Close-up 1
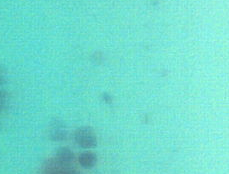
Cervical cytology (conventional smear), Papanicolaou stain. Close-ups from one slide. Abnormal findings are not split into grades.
{"screening_result": "not interpretable"}
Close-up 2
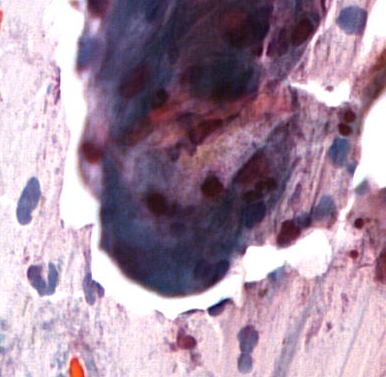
{"screening_result": "not interpretable"}
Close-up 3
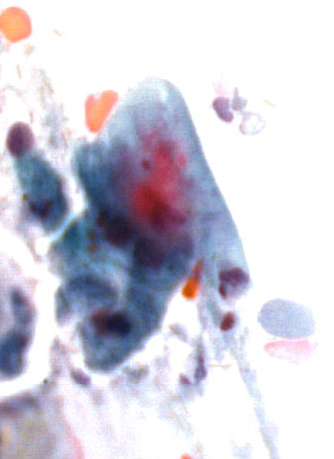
{"screening_result": "not interpretable"}
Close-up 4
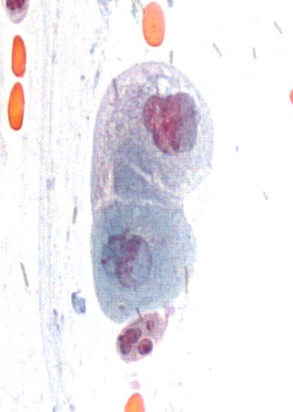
{"screening_result": "abnormal cells (epithelial cell abnormality)"}
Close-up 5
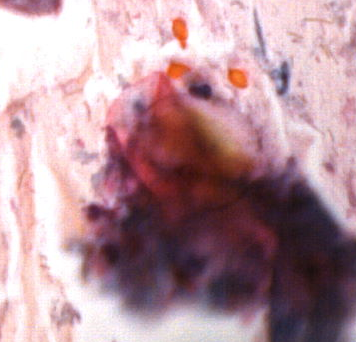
{"screening_result": "not interpretable"}
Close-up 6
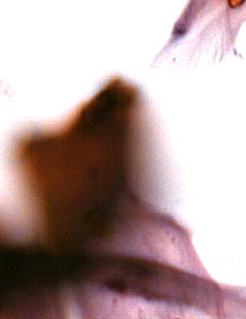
{"screening_result": "not interpretable"}